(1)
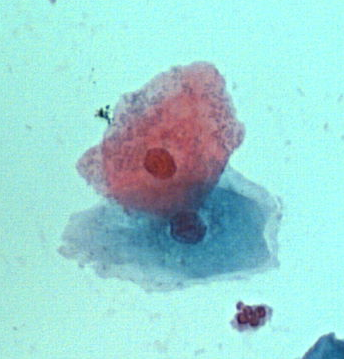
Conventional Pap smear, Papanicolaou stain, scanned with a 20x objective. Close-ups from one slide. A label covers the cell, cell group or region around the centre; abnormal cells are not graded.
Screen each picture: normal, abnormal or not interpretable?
Interpretation: negative for intraepithelial lesion or malignancy (NILM).
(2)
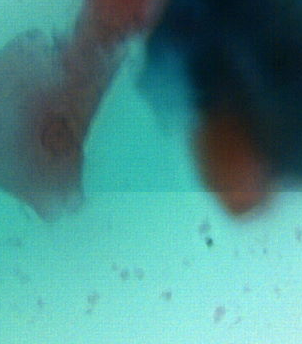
Seen here: not suitable for evaluation.
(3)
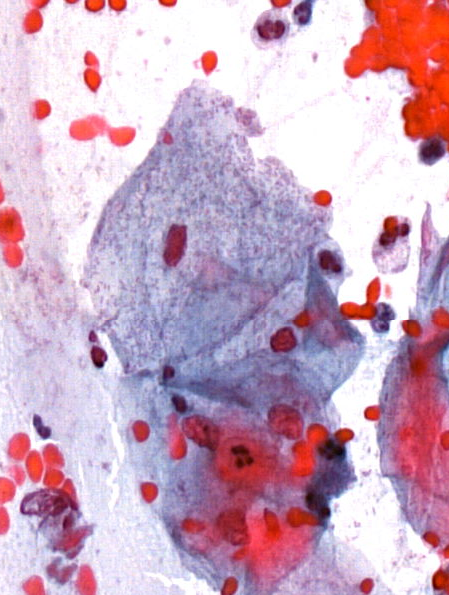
Classified as negative for intraepithelial lesion or malignancy (NILM).
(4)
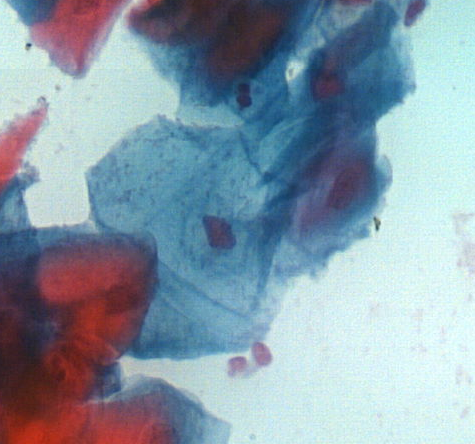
Seen here: negative for intraepithelial lesion or malignancy (NILM).